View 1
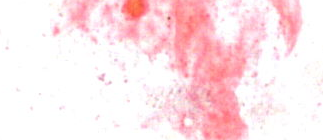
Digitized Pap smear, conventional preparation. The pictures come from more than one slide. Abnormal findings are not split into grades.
Screening result: not interpretable
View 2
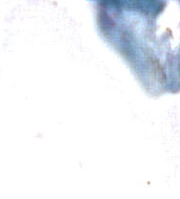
Screening result: not interpretable
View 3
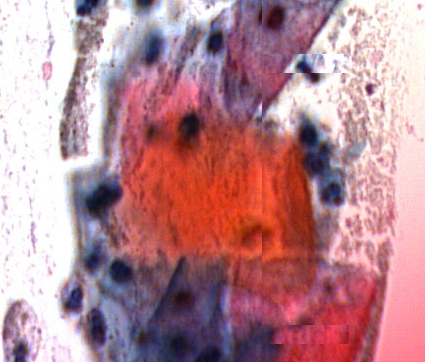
Screening result: not interpretable
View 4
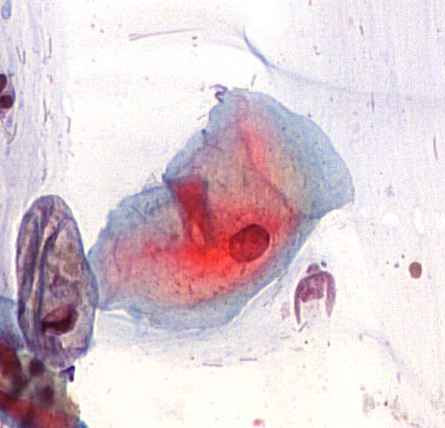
Screening result: no epithelial abnormality (NILM)
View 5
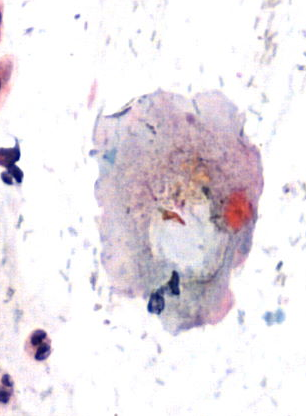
Screening result: not interpretable
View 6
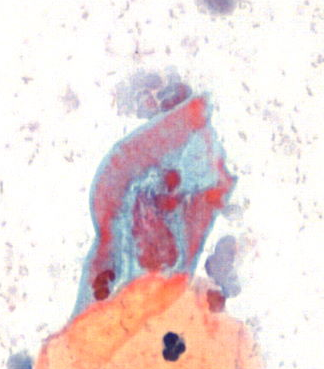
Screening result: epithelial cell abnormality
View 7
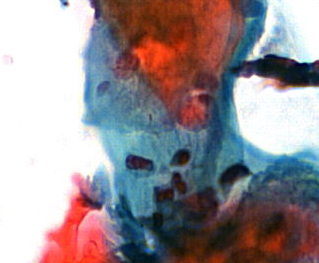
Screening result: no epithelial abnormality (NILM)
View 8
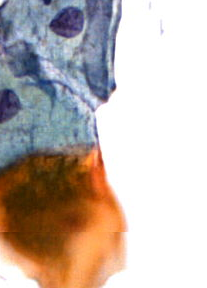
Screening result: not interpretable